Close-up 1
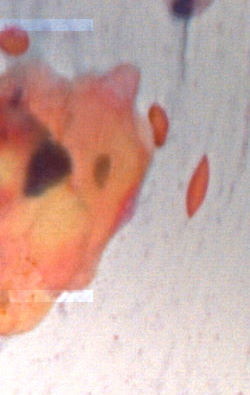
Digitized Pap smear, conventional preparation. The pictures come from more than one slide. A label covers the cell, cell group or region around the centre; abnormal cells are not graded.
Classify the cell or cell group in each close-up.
Seen here: abnormal cells (epithelial cell abnormality).
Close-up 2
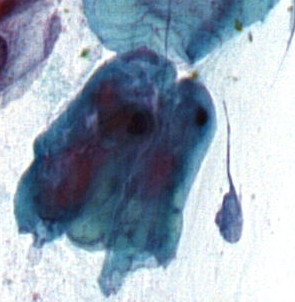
Interpretation: abnormal cells (epithelial cell abnormality).
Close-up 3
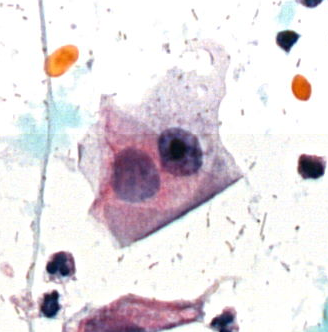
Interpretation: abnormal cells (epithelial cell abnormality).
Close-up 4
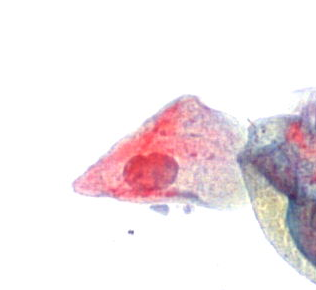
Read as abnormal cells (epithelial cell abnormality).
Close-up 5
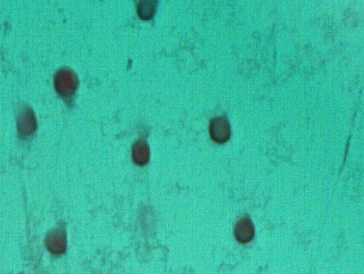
Read as not suitable for evaluation.